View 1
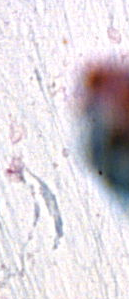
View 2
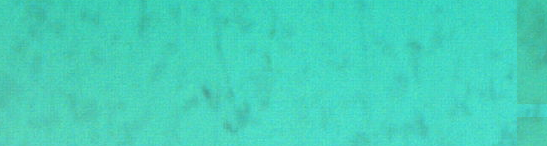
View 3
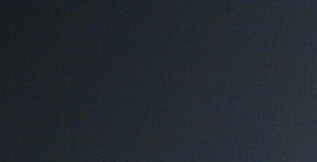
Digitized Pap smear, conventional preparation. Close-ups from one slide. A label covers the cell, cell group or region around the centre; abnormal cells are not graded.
View 1: not interpretable
View 2: not interpretable
View 3: not interpretable